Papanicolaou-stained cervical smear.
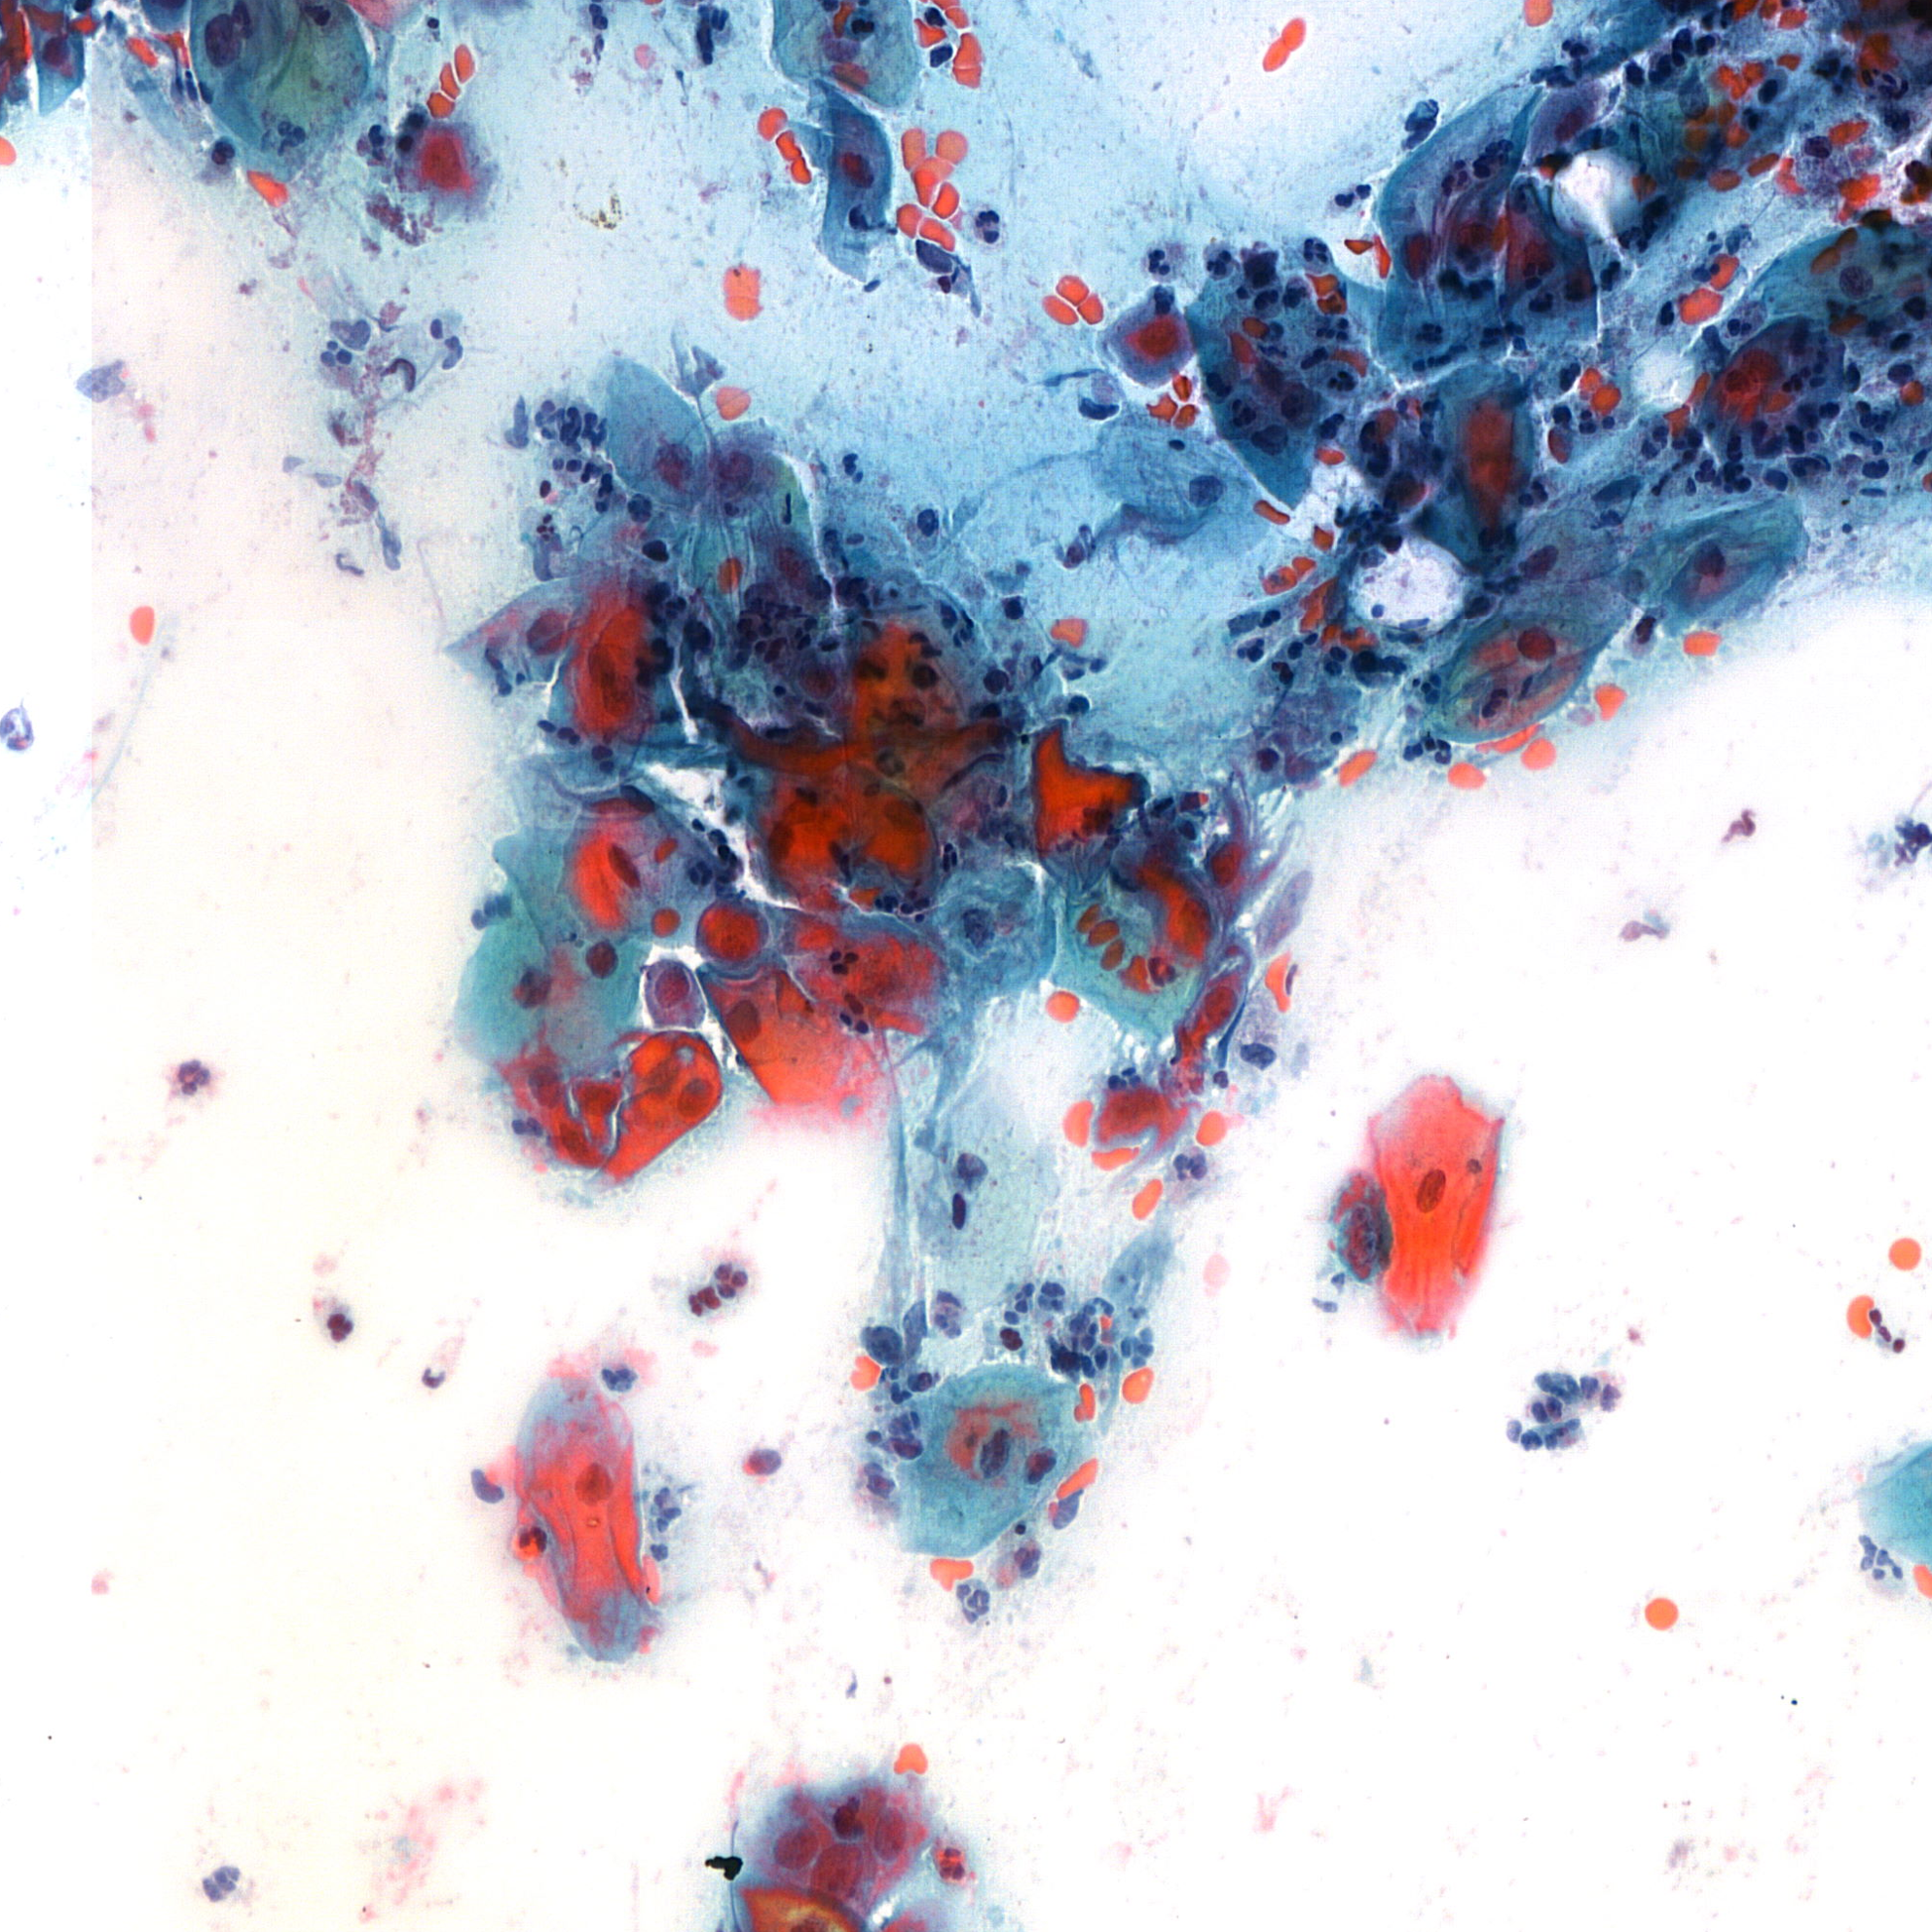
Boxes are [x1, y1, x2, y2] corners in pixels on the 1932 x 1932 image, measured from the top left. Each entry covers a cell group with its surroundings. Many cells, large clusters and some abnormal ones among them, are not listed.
1. Abnormal cells (epithelial cell abnormality): [128, 0, 454, 263]
2. Normal cells (NILM): [402, 1273, 761, 1752]